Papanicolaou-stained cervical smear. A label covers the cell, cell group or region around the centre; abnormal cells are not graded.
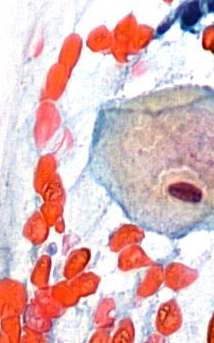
Seen here: not interpretable.